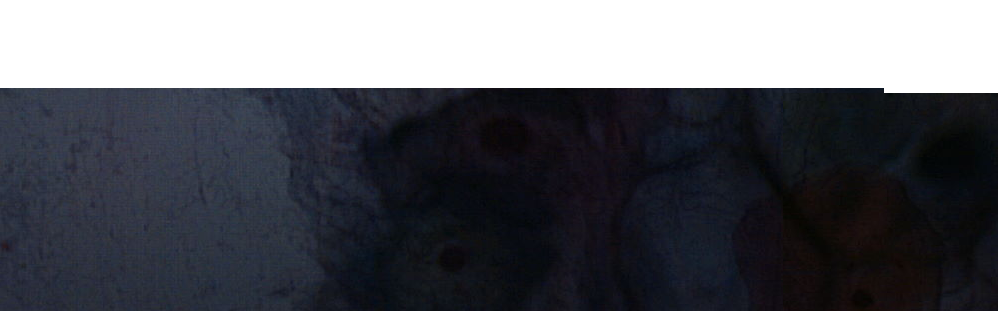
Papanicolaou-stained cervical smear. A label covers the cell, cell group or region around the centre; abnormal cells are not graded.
Read as not suitable for evaluation.